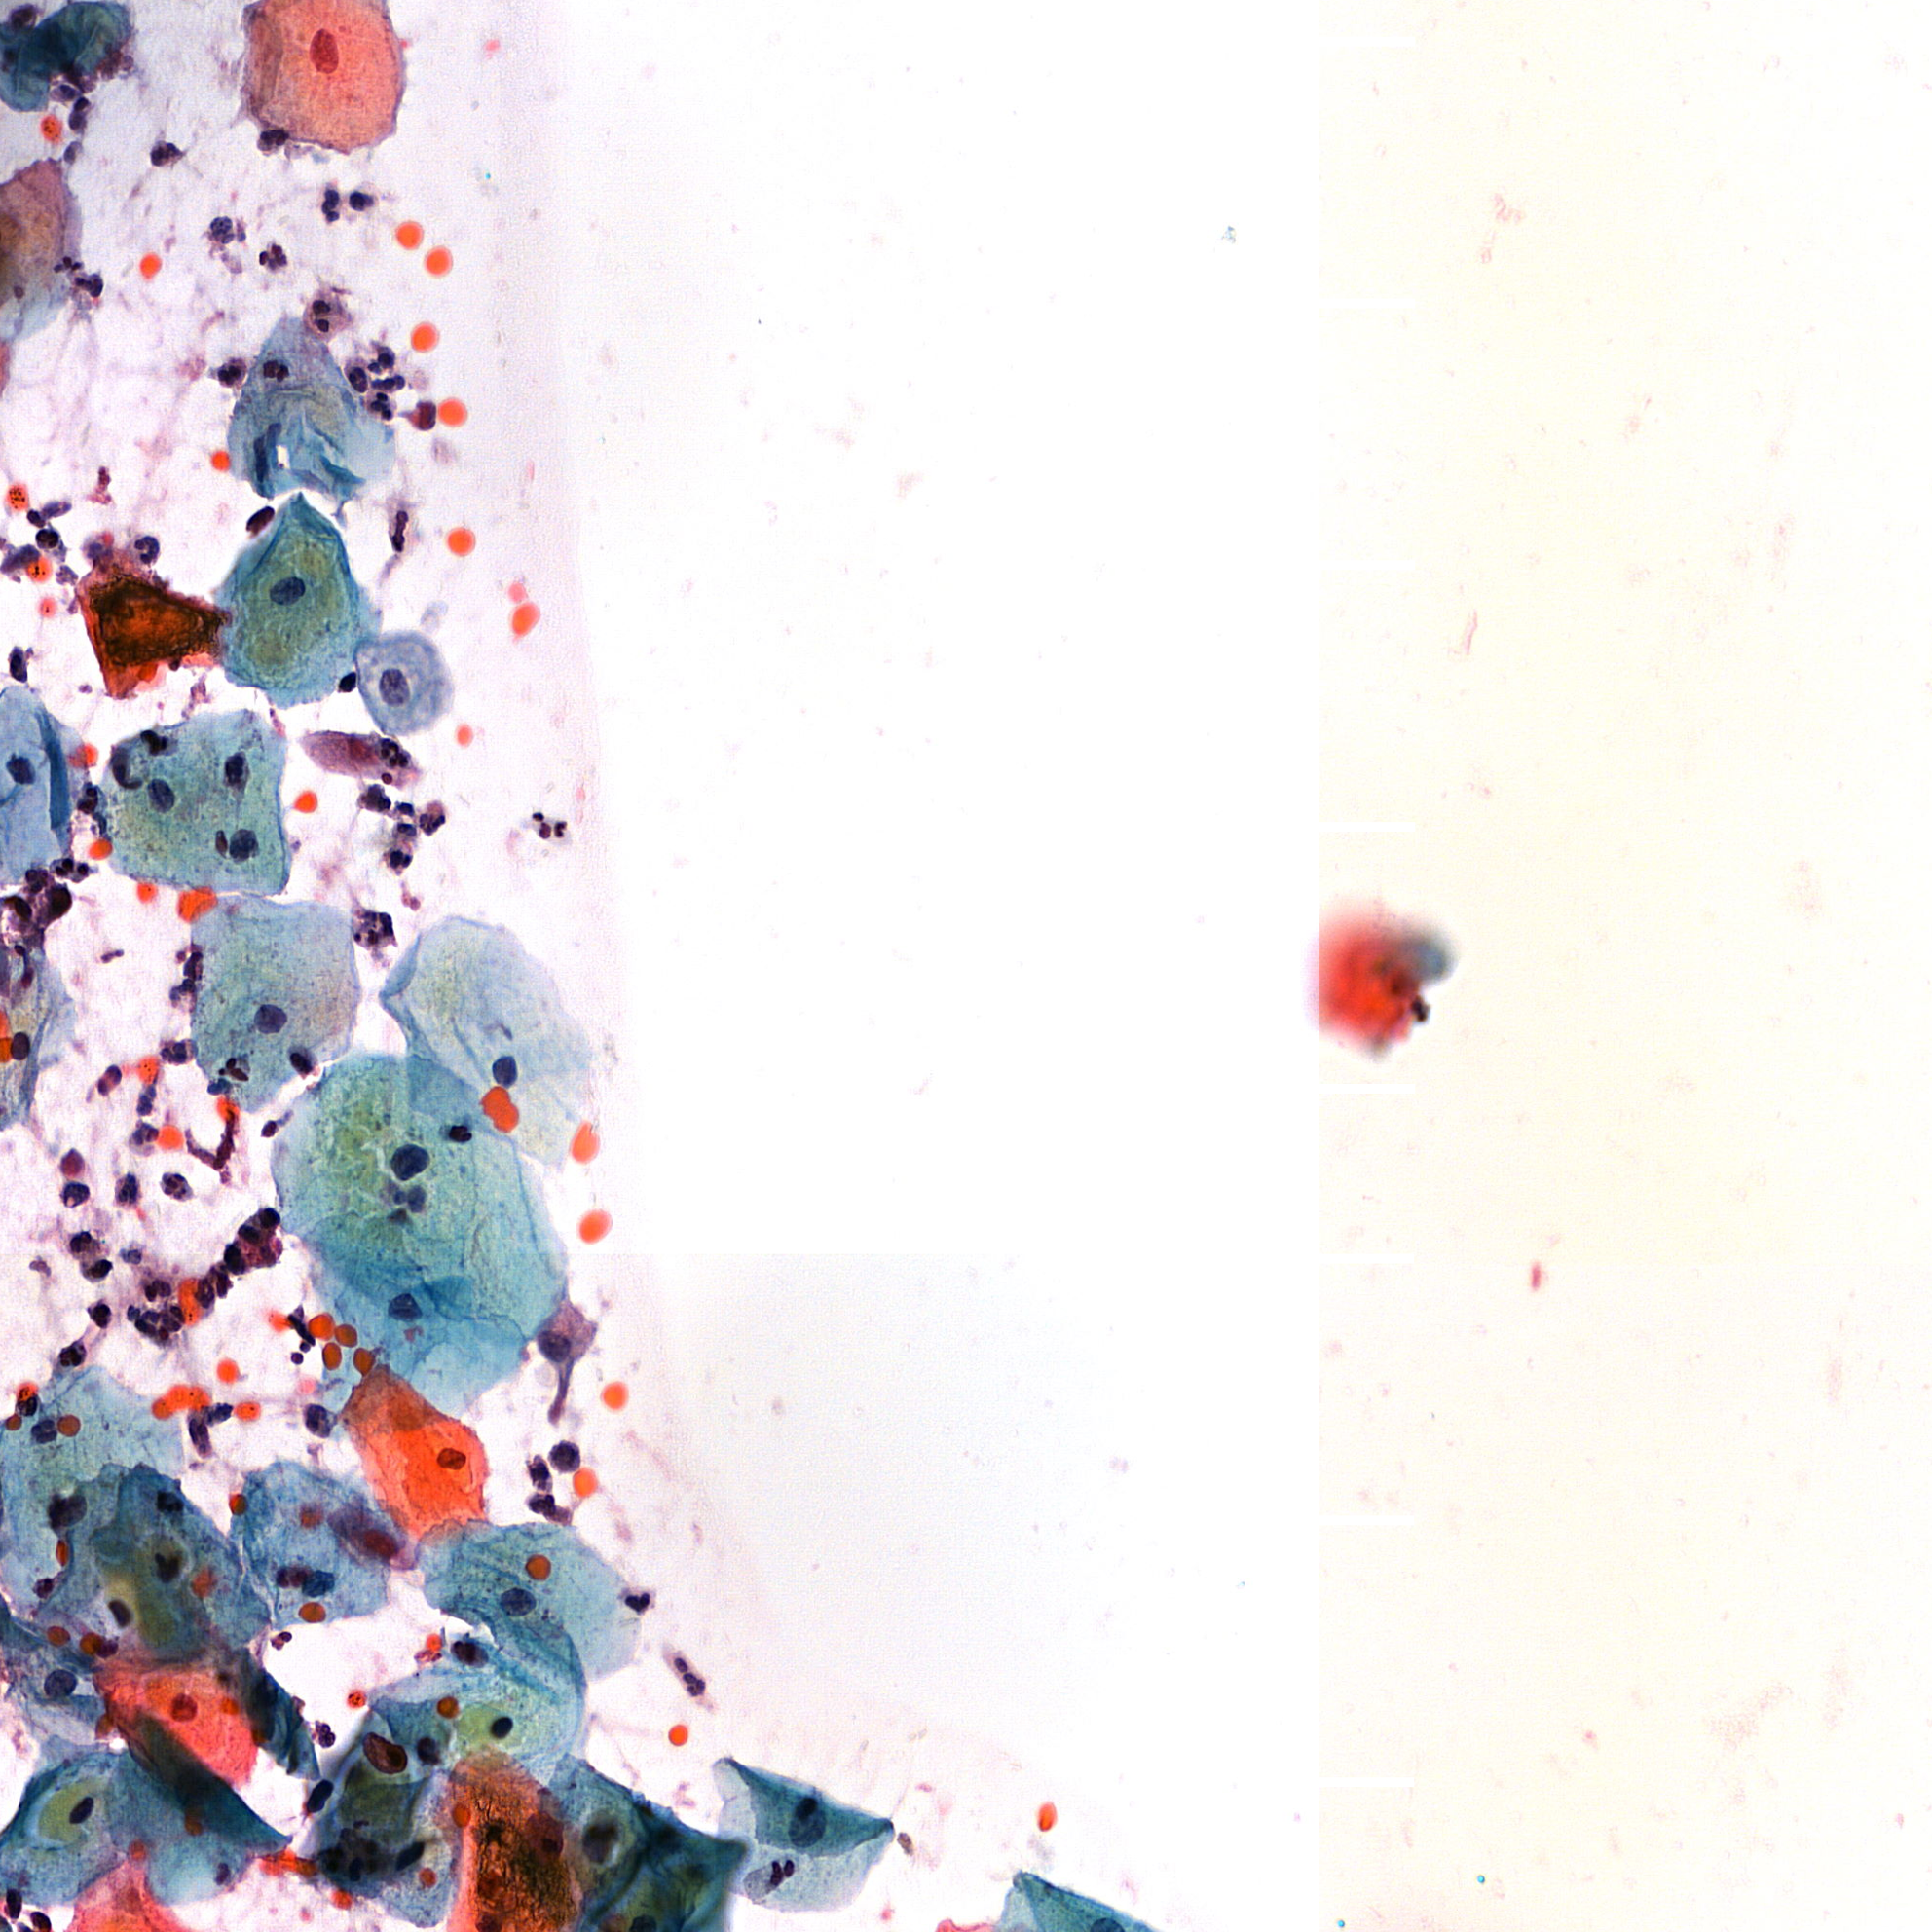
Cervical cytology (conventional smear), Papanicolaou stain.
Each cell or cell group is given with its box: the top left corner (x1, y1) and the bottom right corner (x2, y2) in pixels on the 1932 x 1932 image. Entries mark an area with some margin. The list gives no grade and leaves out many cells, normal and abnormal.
- x1=0, y1=1567, x2=363, y2=1932: no epithelial abnormality (NILM)
- x1=648, y1=1681, x2=965, y2=1932: abnormal epithelial cells